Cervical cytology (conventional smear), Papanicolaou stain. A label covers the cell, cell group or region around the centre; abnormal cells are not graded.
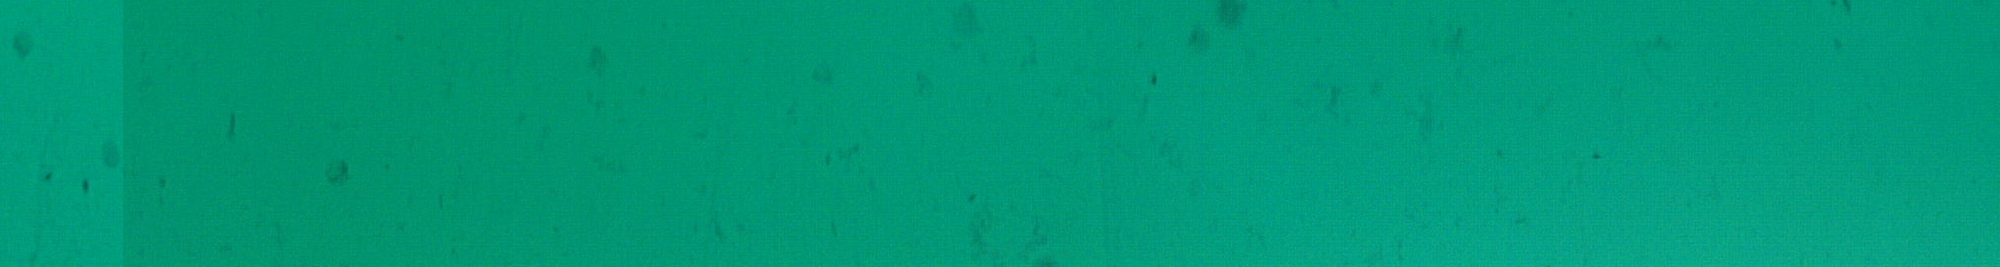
Classified as not interpretable.